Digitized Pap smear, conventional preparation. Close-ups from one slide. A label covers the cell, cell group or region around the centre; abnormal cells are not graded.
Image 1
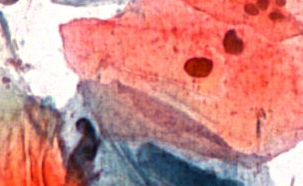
{"screening_result": "normal cells (NILM)"}
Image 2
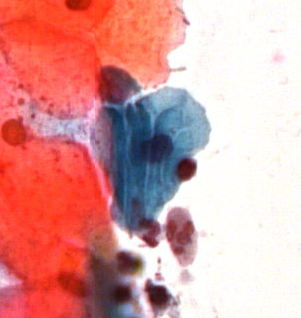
{"screening_result": "not interpretable"}
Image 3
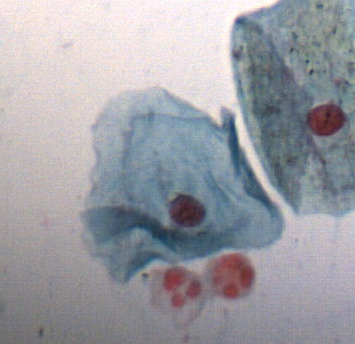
{"screening_result": "normal cells (NILM)"}